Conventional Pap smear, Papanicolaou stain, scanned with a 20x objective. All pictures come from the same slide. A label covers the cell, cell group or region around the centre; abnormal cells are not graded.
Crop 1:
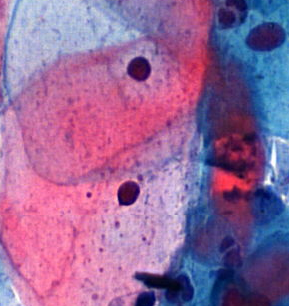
Interpretation: normal, NILM.
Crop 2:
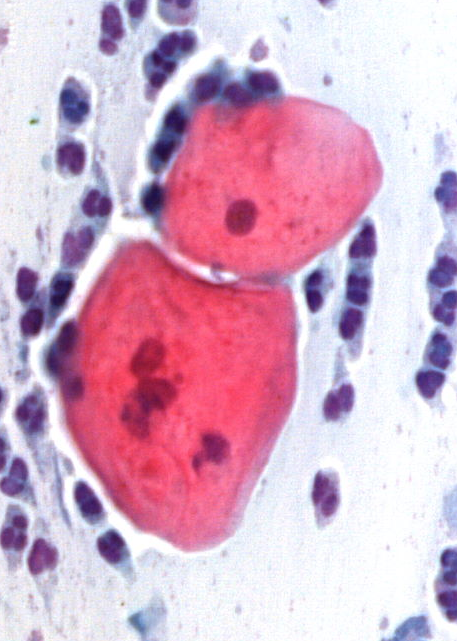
Seen here: normal, NILM.
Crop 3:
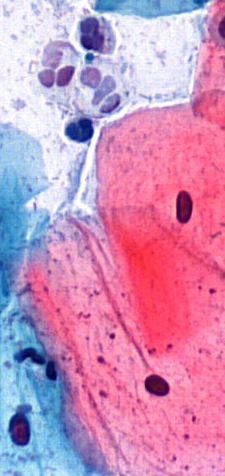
Normal, NILM.
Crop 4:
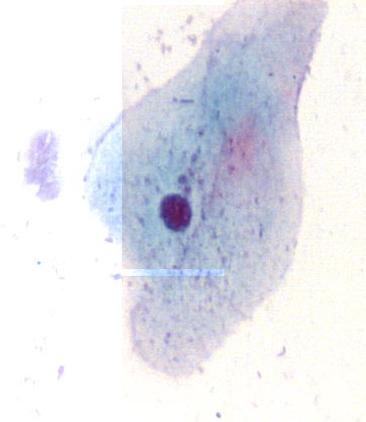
Read as normal, NILM.
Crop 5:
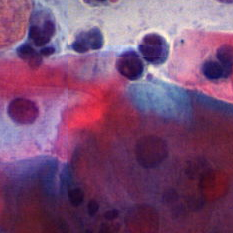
Read as normal, NILM.